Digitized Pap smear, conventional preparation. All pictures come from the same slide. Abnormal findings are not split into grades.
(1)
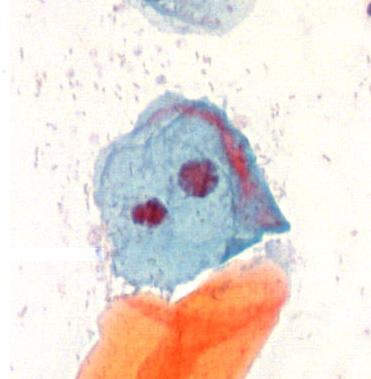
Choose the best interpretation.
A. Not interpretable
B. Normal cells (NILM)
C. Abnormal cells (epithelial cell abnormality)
B. Normal cells (NILM)
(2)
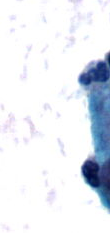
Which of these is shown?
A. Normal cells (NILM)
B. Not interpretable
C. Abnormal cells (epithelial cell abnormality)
B. Not interpretable